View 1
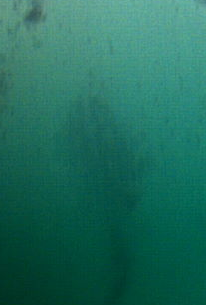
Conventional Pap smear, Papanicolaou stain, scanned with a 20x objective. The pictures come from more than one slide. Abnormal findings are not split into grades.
Screening result: not interpretable
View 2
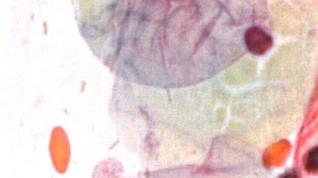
Screening result: not interpretable
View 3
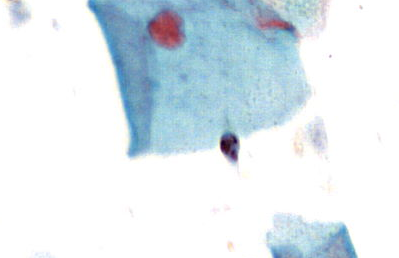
Screening result: negative for intraepithelial lesion or malignancy (NILM)
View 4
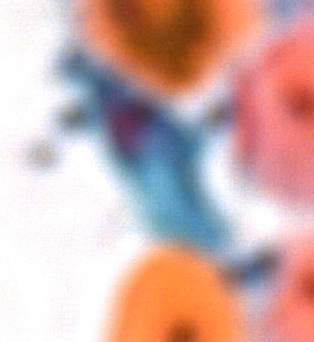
Screening result: not interpretable
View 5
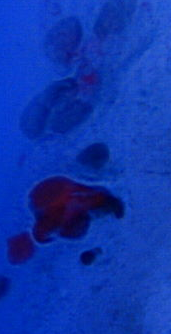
Screening result: not interpretable
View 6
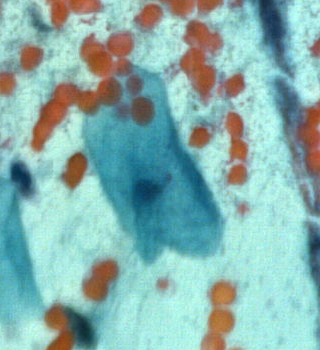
Screening result: negative for intraepithelial lesion or malignancy (NILM)